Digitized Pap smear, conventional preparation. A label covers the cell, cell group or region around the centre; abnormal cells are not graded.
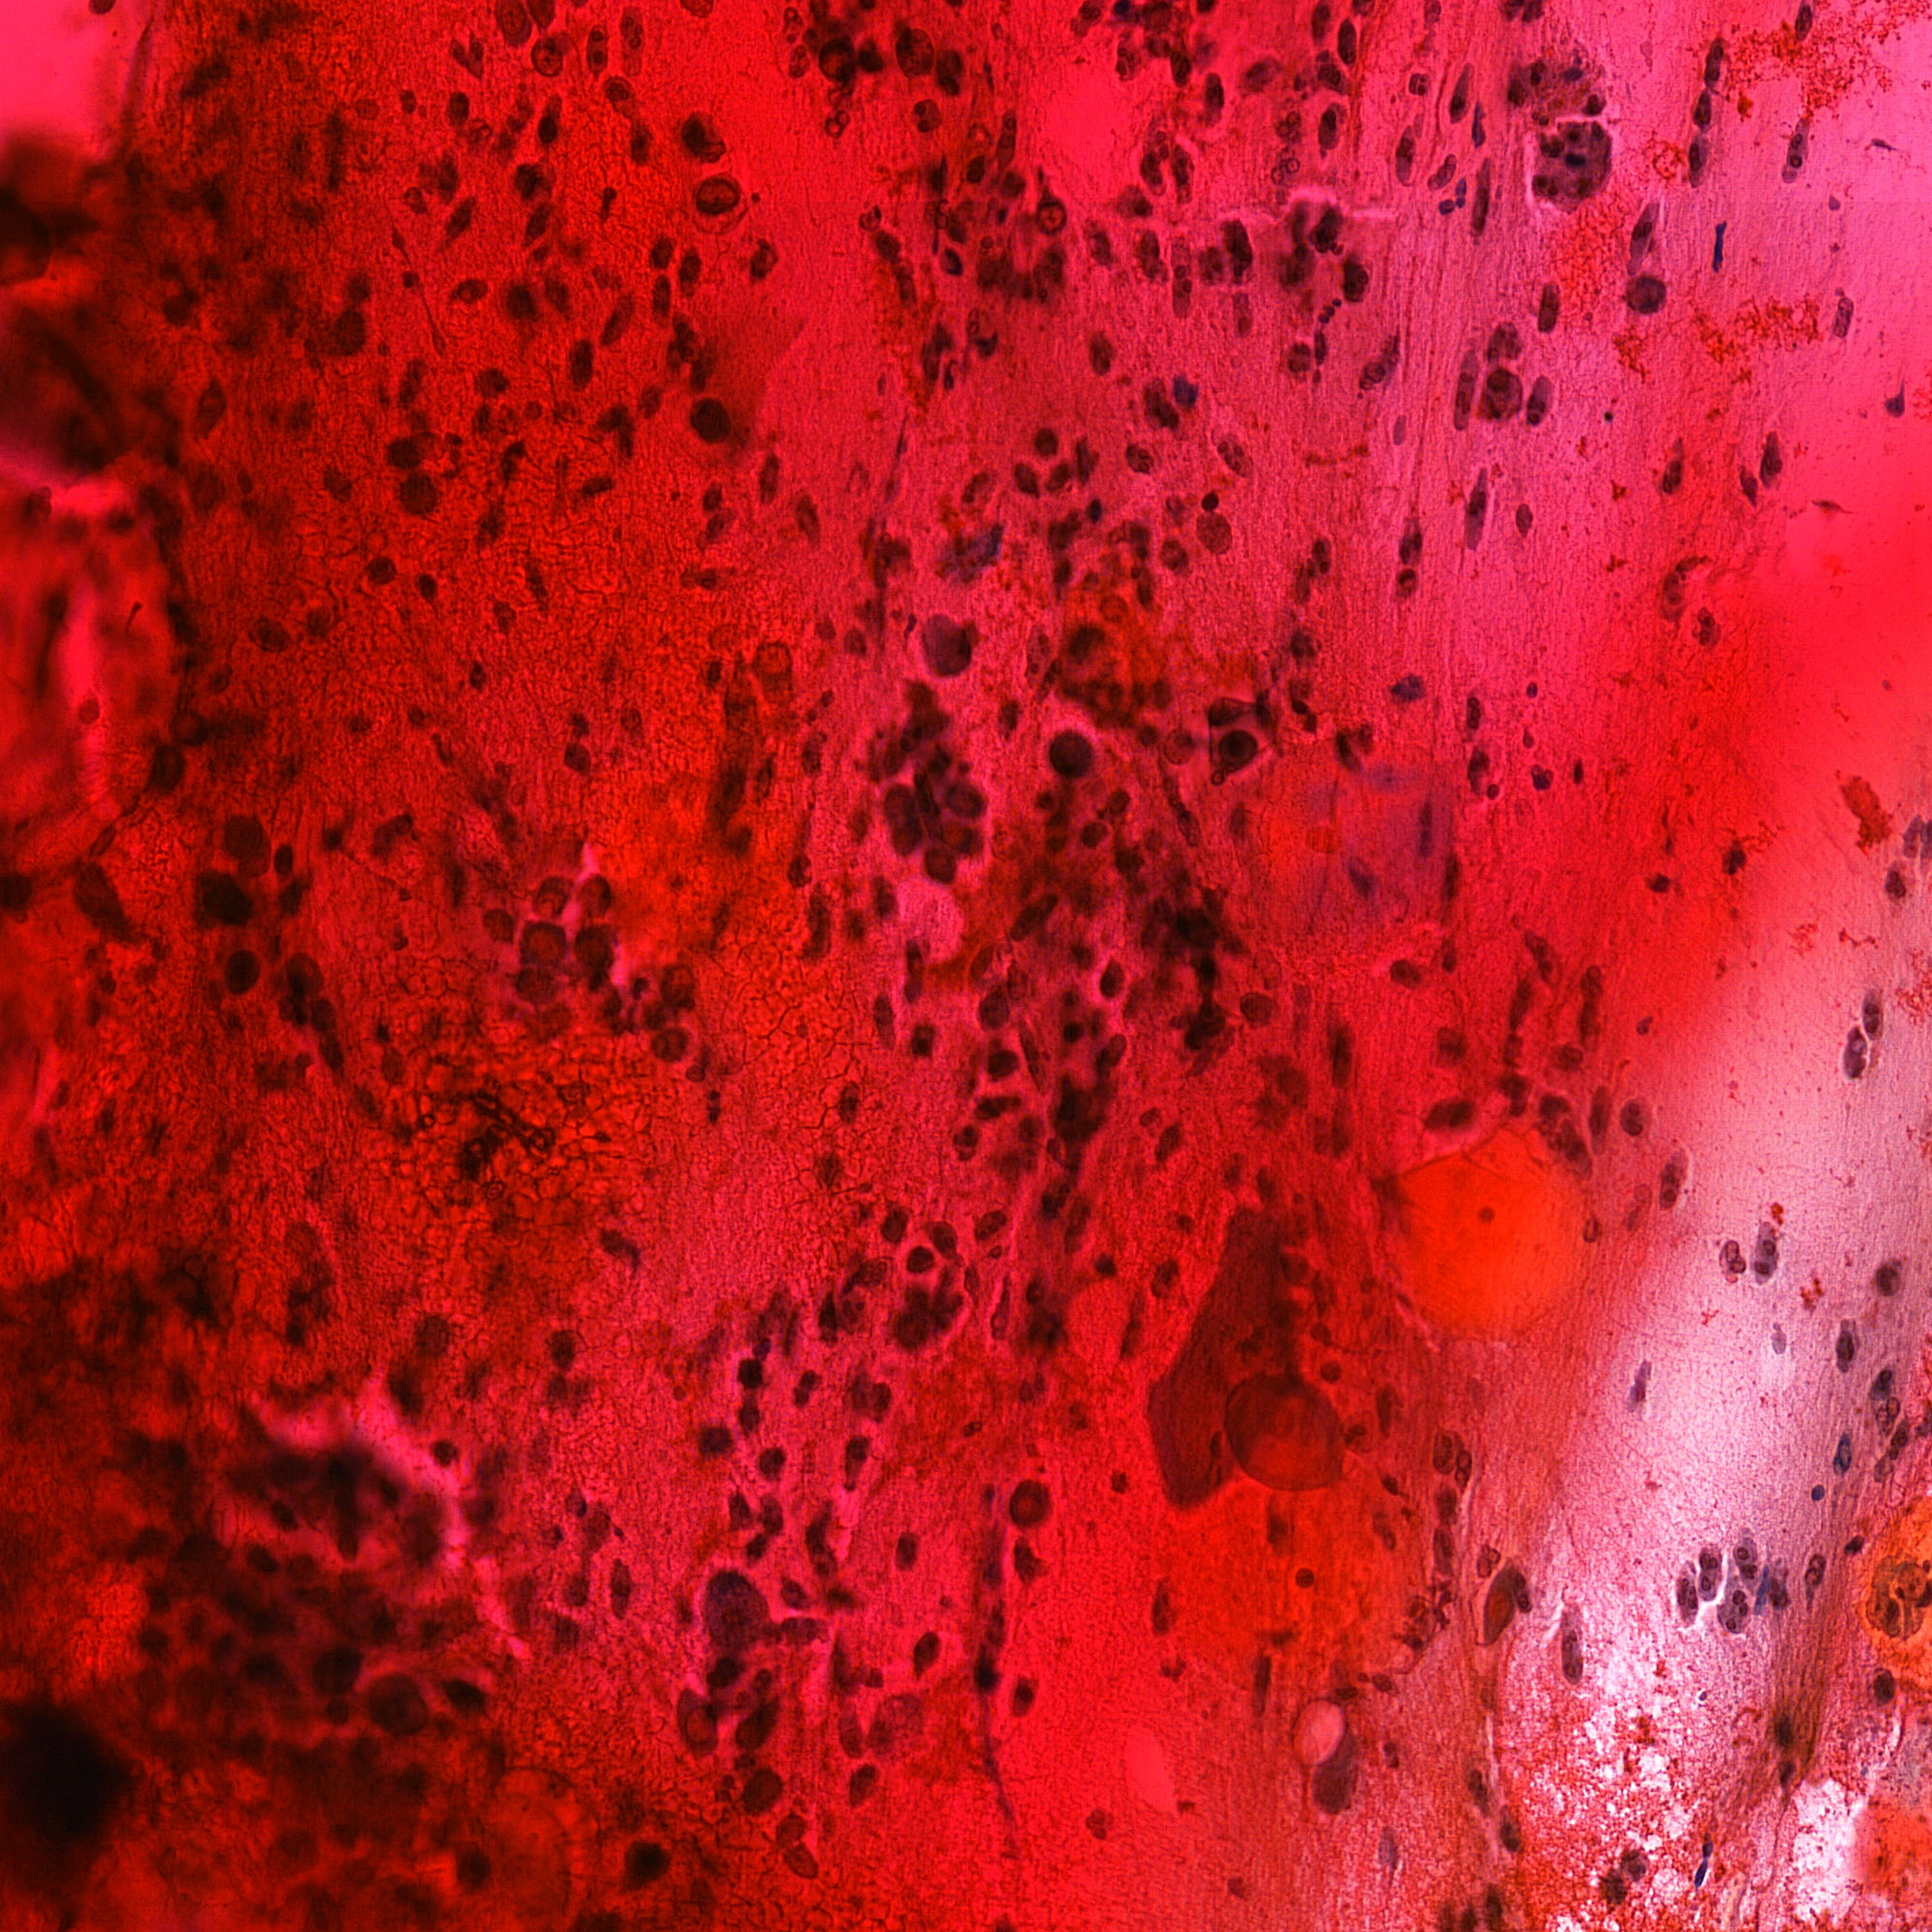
Classified as not interpretable.